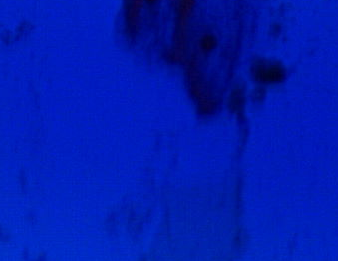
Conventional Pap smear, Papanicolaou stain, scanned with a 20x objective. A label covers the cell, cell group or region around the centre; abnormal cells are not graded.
Classified as not suitable for evaluation.